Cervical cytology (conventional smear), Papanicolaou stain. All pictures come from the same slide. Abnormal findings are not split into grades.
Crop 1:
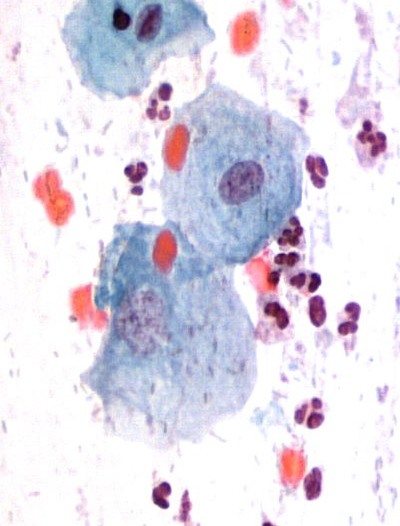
Screening result: normal, NILM
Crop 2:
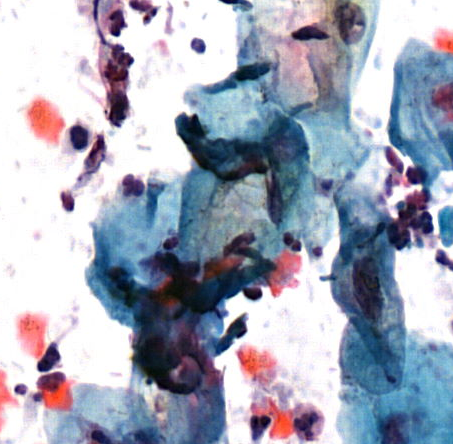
Screening result: epithelial cell abnormality
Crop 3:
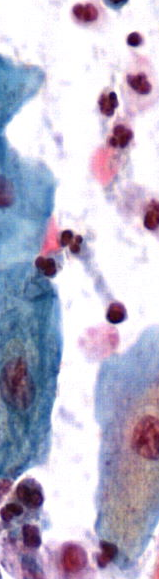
Screening result: unsuitable for assessment
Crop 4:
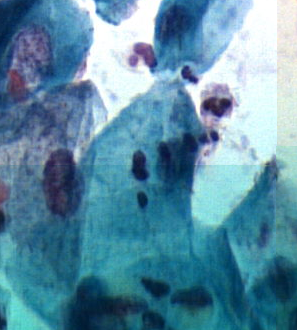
Screening result: epithelial cell abnormality
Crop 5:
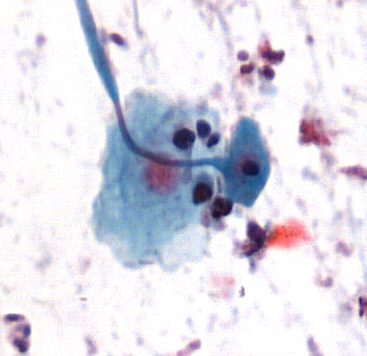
Screening result: normal, NILM
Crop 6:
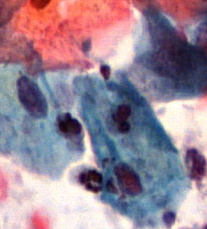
Screening result: normal, NILM